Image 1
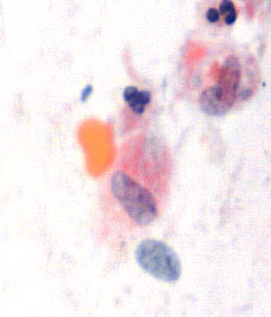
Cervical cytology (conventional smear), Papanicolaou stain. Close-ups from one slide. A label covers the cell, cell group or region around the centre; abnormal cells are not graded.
Screening result: not interpretable
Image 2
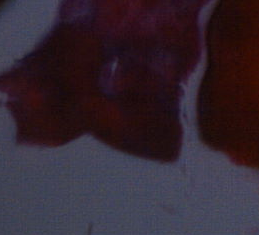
Screening result: not interpretable
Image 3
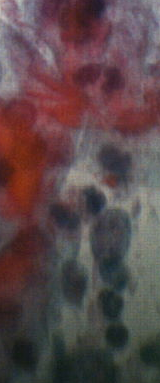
Screening result: not interpretable